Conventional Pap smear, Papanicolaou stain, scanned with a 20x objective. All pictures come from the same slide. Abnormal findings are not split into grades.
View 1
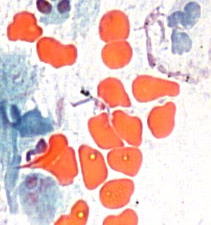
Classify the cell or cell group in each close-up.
Read as not suitable for evaluation.
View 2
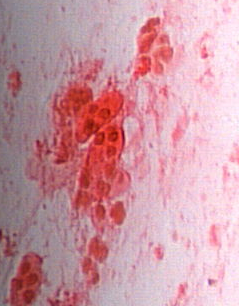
Not suitable for evaluation.
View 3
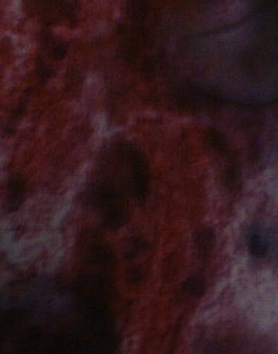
Interpretation: not suitable for evaluation.
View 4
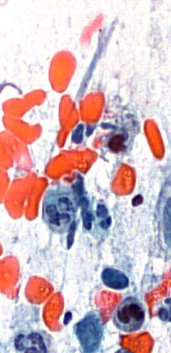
Classified as not suitable for evaluation.
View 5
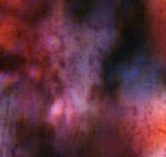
Not suitable for evaluation.